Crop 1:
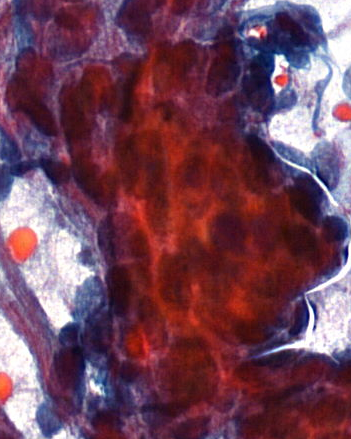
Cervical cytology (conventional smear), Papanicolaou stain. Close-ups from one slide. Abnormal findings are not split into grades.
Screening result: epithelial cell abnormality
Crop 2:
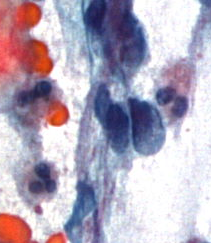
Screening result: epithelial cell abnormality
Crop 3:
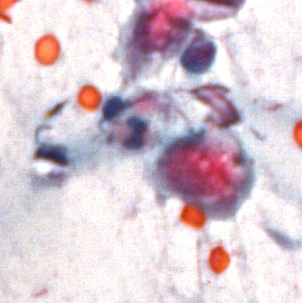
Screening result: epithelial cell abnormality